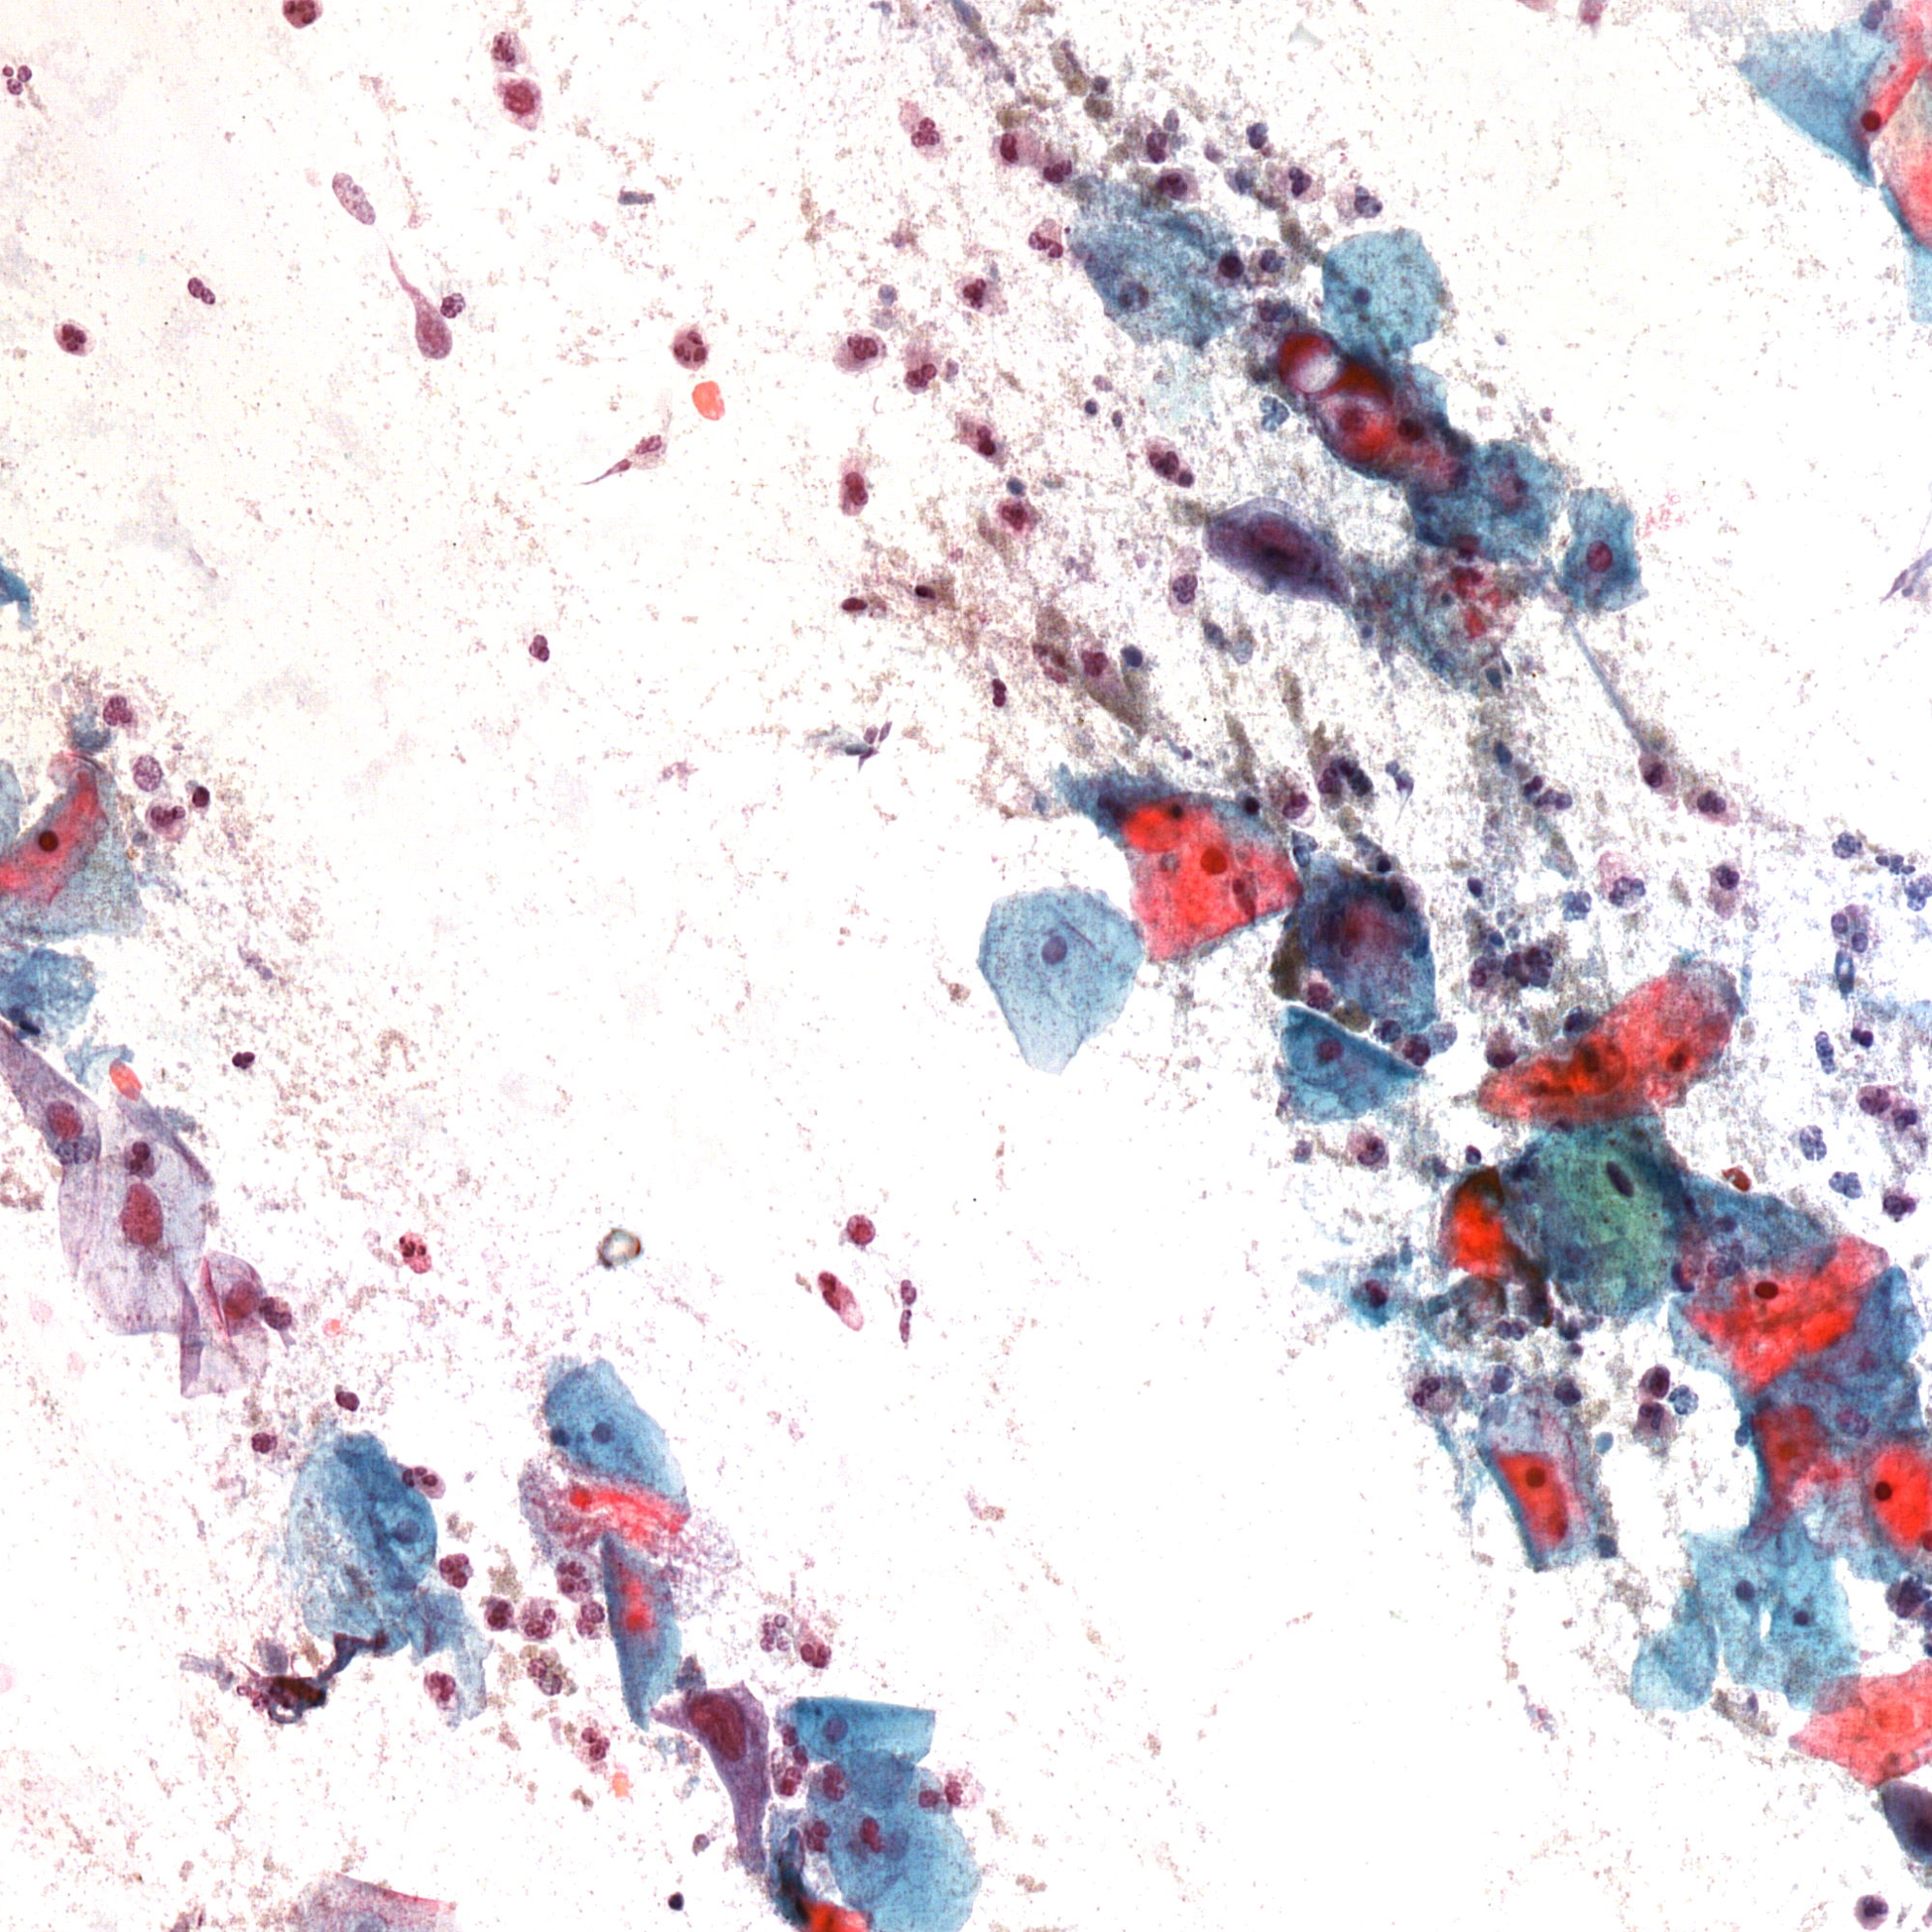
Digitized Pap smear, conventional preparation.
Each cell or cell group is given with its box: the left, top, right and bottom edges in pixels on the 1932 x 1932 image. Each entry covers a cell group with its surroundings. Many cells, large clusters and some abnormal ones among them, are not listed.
Abnormal epithelial cells: left=12, top=1036, right=284, bottom=1342; left=17, top=1164, right=349, bottom=1432
Normal cells (NILM): left=886, top=793, right=1223, bottom=1149
Unsuitable for assessment: left=209, top=1356, right=552, bottom=1739